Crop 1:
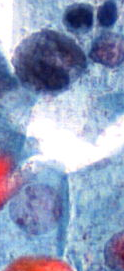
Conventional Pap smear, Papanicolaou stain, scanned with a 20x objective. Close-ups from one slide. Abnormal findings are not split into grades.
Screening result: abnormal epithelial cells
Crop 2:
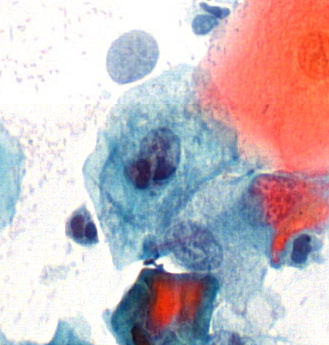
Screening result: abnormal epithelial cells
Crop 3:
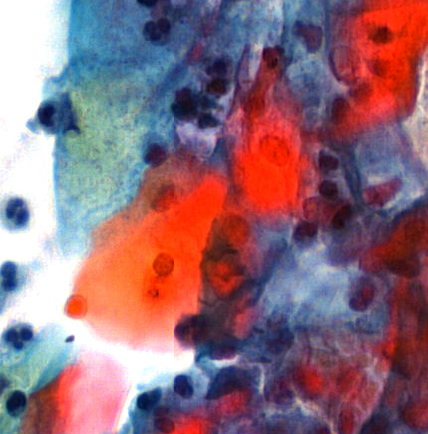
Screening result: no epithelial abnormality (NILM)
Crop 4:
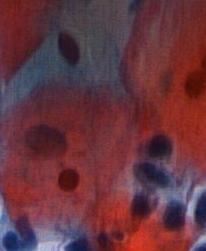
Screening result: no epithelial abnormality (NILM)
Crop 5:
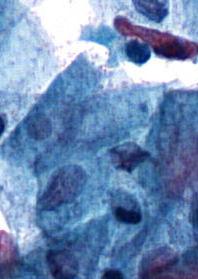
Screening result: no epithelial abnormality (NILM)